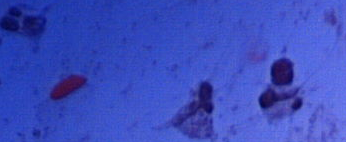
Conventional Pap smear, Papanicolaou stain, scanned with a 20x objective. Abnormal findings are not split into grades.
Seen here: unsuitable for assessment.